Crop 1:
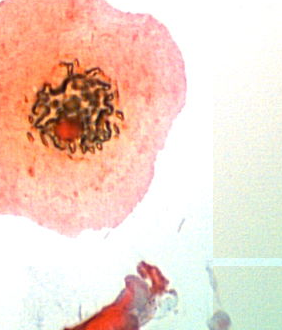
Cervical cytology (conventional smear), Papanicolaou stain.
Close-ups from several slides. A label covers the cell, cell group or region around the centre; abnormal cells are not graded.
Seen here: not suitable for evaluation.
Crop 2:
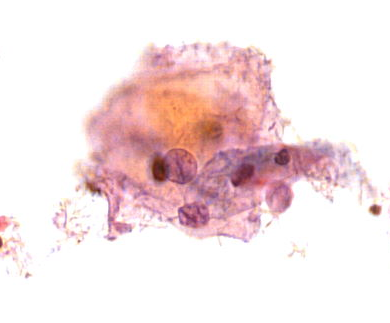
Normal, NILM.
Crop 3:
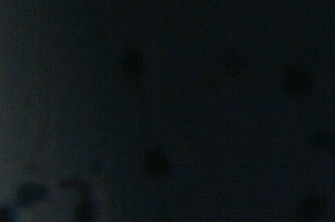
Not suitable for evaluation.
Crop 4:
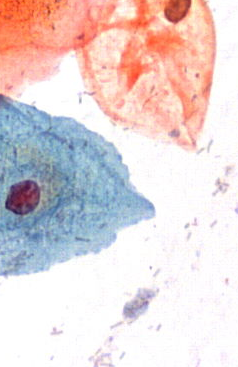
Classified as normal, NILM.
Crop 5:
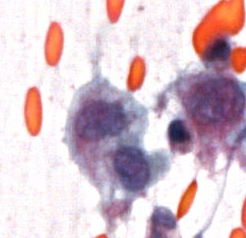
Interpretation: abnormal cells (epithelial cell abnormality).